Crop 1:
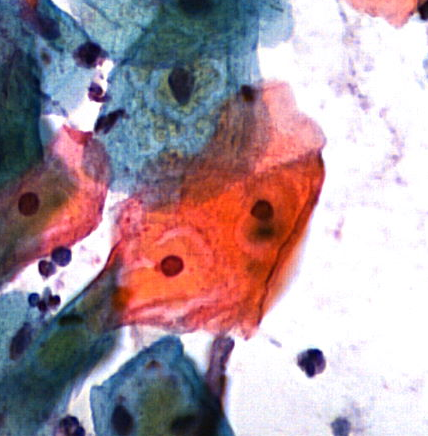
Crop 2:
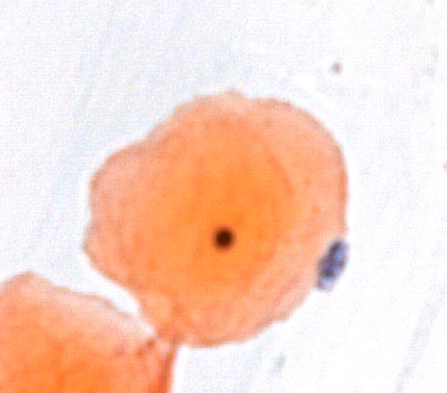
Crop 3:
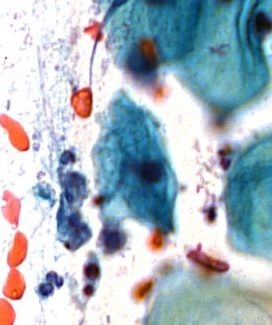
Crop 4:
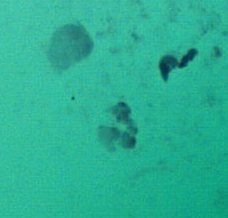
Papanicolaou-stained cervical smear.
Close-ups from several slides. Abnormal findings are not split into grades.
Crop 1: normal cells (NILM)
Crop 2: normal cells (NILM)
Crop 3: normal cells (NILM)
Crop 4: not suitable for evaluation